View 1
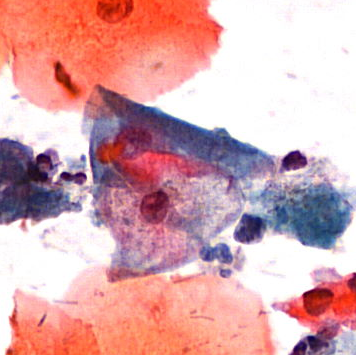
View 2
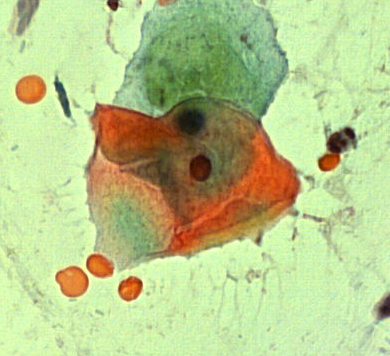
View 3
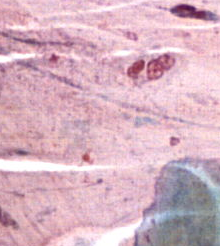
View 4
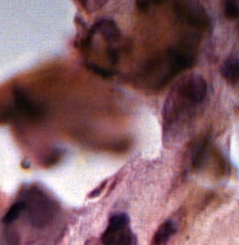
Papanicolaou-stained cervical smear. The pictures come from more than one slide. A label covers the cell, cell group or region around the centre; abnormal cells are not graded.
View 1: no epithelial abnormality (NILM)
View 2: no epithelial abnormality (NILM)
View 3: not interpretable
View 4: not interpretable